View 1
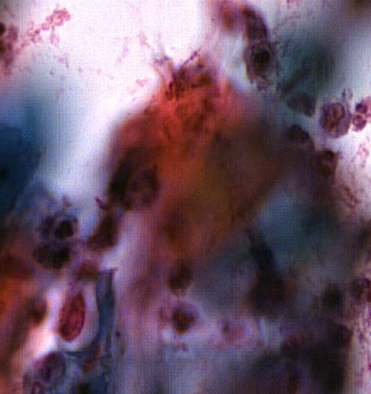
Papanicolaou-stained cervical smear.
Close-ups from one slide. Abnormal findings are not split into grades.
Screening result: unsuitable for assessment
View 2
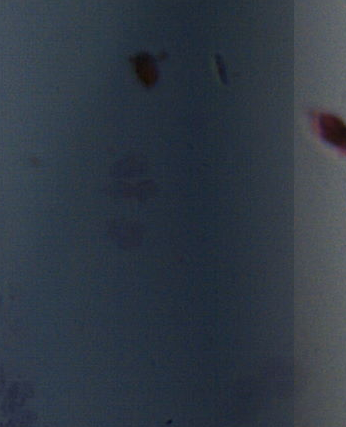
Screening result: unsuitable for assessment
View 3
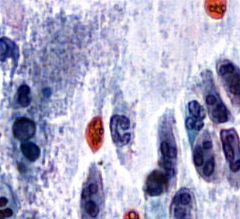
Screening result: unsuitable for assessment